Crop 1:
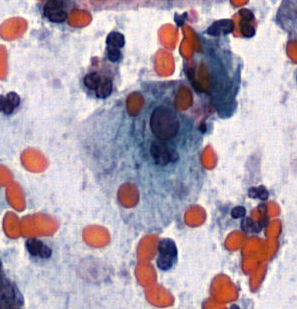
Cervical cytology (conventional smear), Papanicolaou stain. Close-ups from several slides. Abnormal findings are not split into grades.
Classified as normal, NILM.
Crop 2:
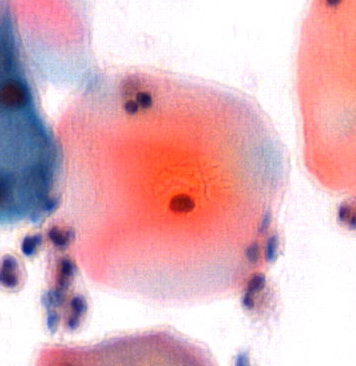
Classified as normal, NILM.
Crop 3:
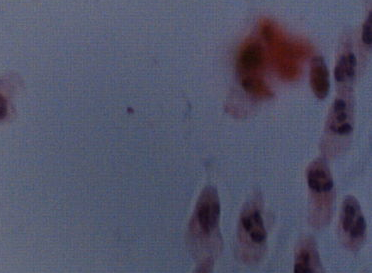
Interpretation: normal, NILM.